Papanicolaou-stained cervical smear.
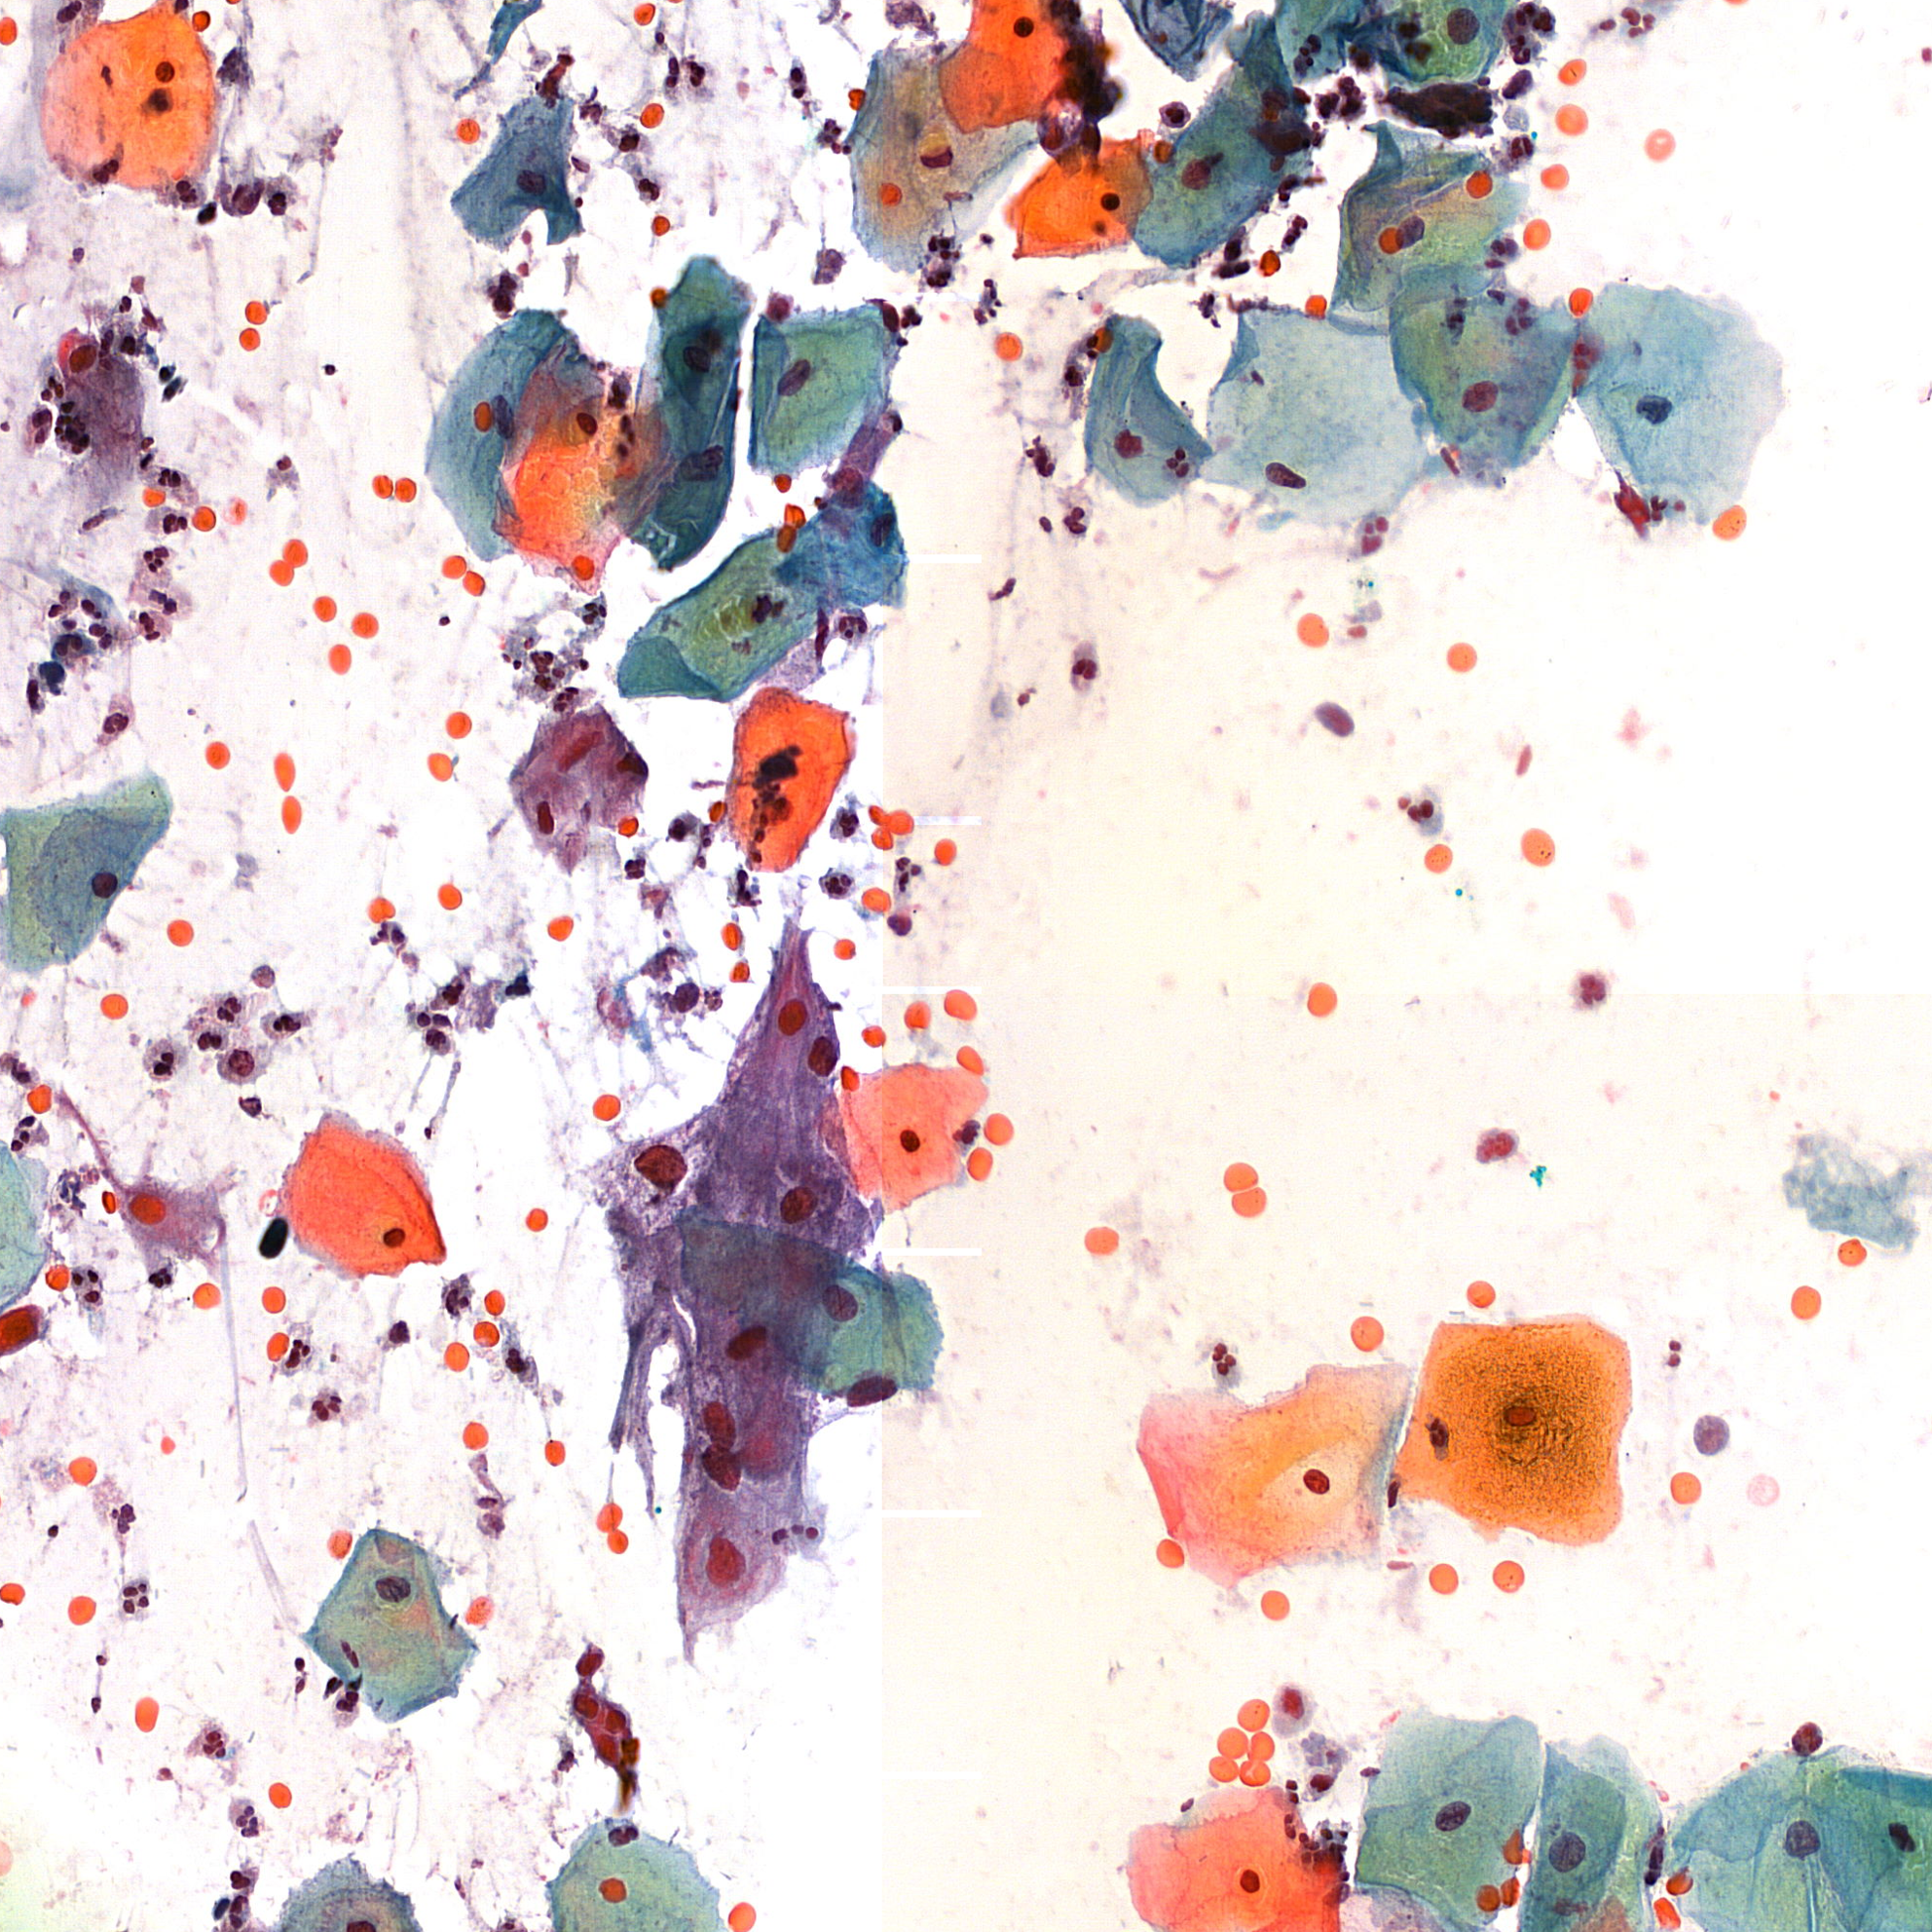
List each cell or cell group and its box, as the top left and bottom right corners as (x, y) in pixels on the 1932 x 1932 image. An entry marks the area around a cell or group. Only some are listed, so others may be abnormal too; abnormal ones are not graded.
Epithelial cell abnormality: (586, 1354), (882, 1723)
Normal, NILM: (190, 1029), (542, 1378); (674, 1174), (1028, 1487); (1047, 1722), (1496, 1932)